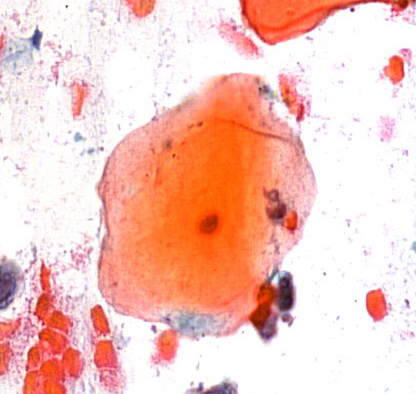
Digitized Pap smear, conventional preparation.
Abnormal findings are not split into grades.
Normal, NILM.